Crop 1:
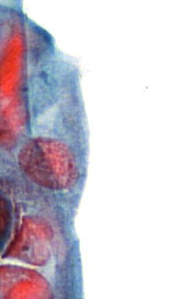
Digitized Pap smear, conventional preparation.
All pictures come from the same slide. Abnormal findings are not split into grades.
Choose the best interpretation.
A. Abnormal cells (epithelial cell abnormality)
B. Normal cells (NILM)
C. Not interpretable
A. Abnormal cells (epithelial cell abnormality)
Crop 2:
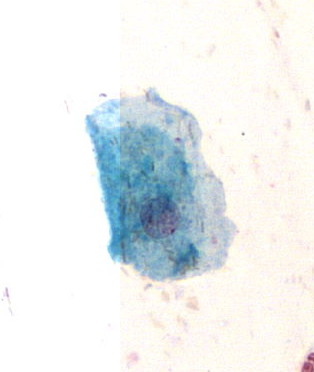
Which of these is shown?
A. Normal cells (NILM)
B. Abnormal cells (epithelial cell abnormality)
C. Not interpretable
A. Normal cells (NILM)
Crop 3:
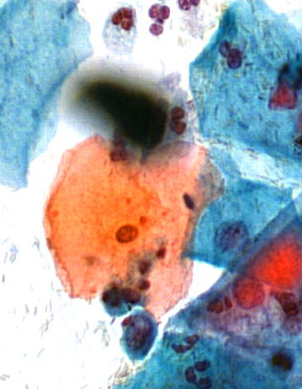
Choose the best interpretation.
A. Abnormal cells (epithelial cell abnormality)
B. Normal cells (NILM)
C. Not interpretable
B. Normal cells (NILM)